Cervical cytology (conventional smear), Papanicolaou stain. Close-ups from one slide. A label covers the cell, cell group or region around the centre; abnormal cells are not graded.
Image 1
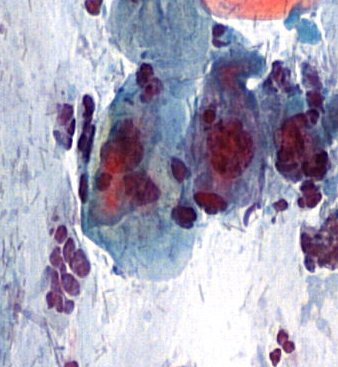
Screening result: abnormal cells (epithelial cell abnormality)
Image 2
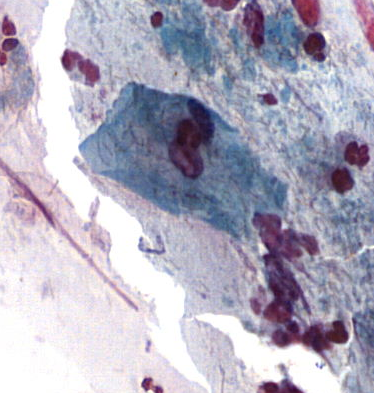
Screening result: normal cells (NILM)
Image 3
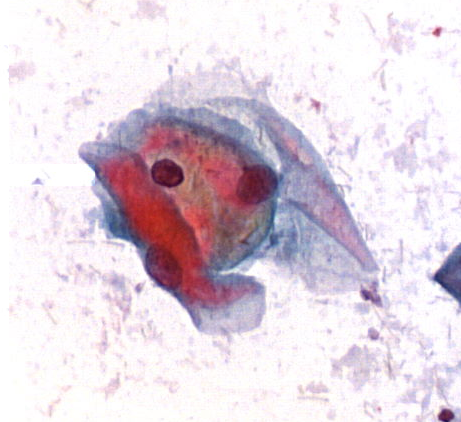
Screening result: normal cells (NILM)
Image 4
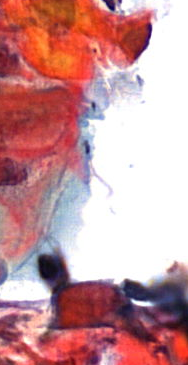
Screening result: not interpretable
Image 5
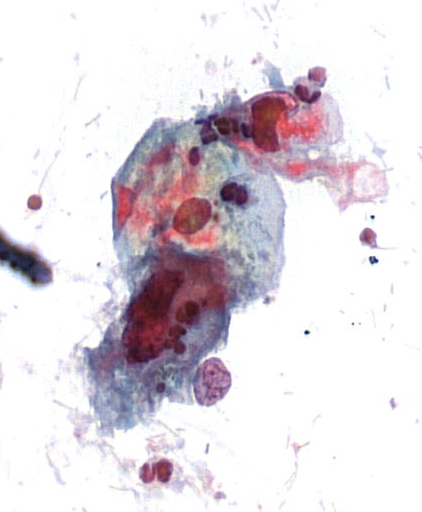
Screening result: normal cells (NILM)